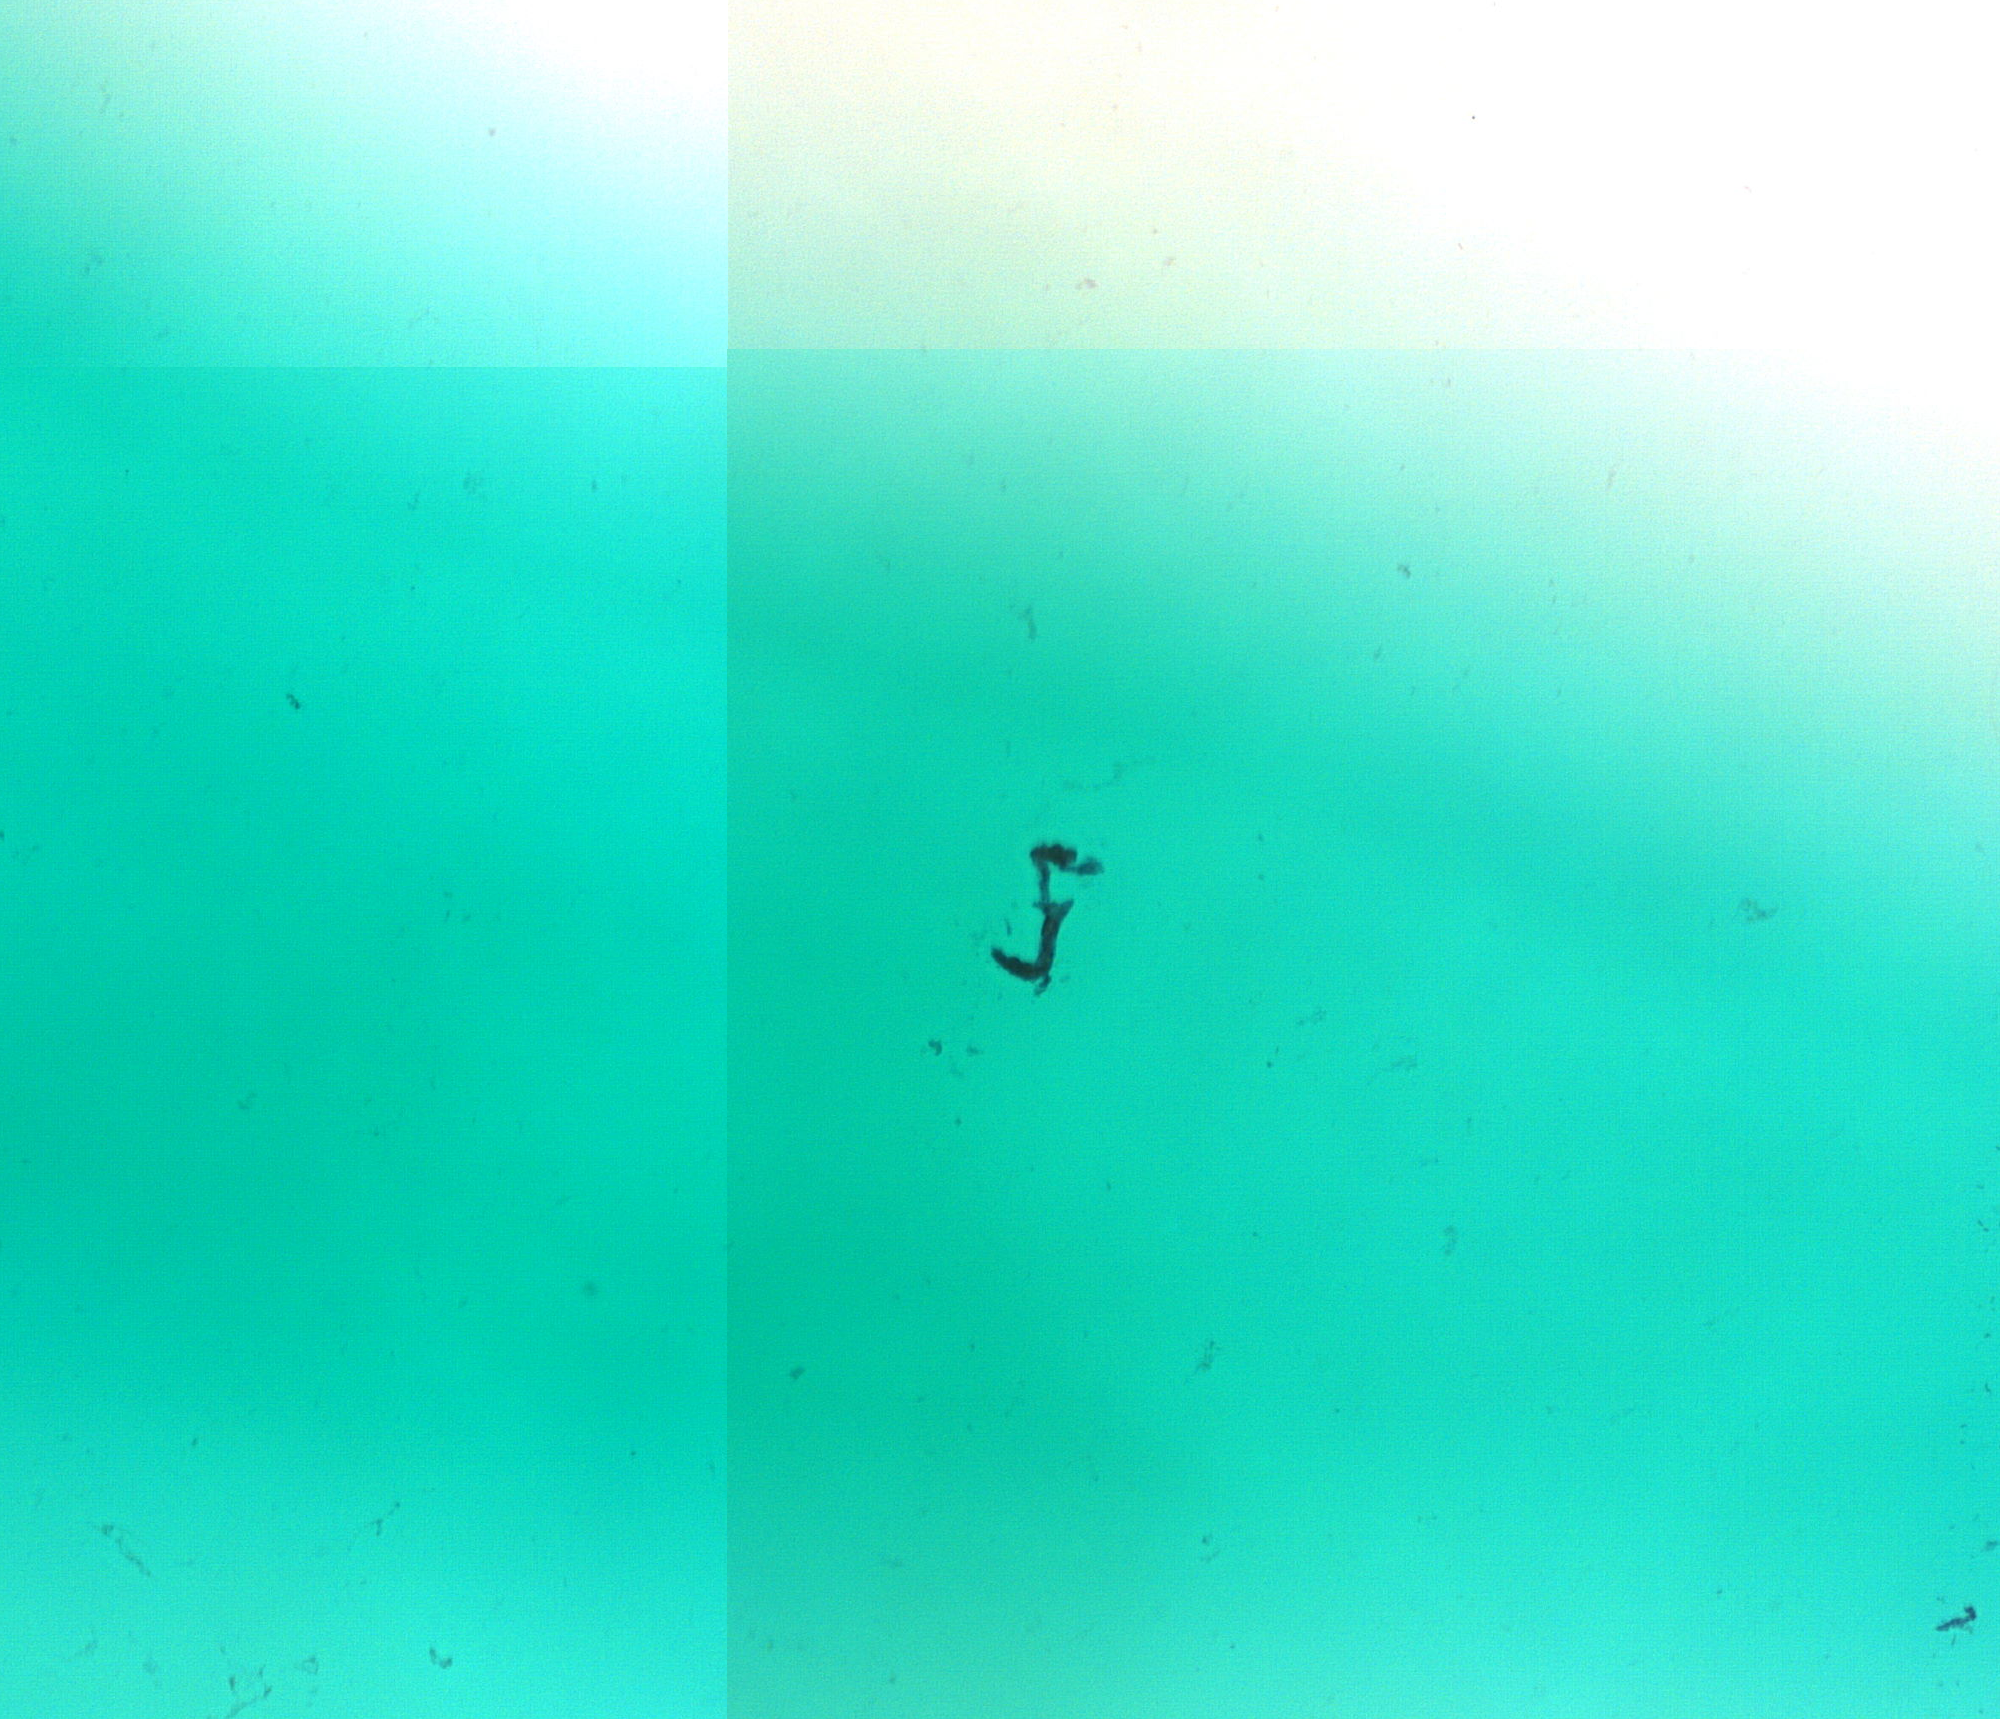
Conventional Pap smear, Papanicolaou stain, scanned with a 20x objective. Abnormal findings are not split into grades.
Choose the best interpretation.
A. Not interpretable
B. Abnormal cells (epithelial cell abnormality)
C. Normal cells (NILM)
A. Not interpretable